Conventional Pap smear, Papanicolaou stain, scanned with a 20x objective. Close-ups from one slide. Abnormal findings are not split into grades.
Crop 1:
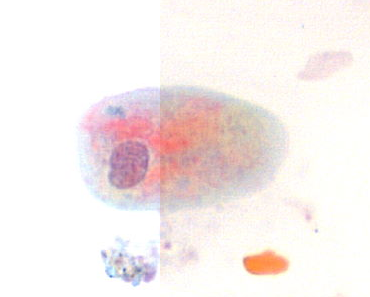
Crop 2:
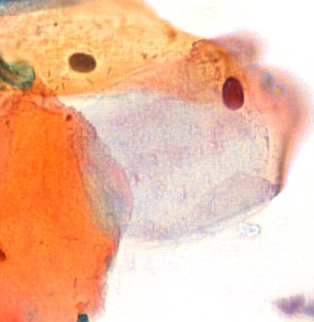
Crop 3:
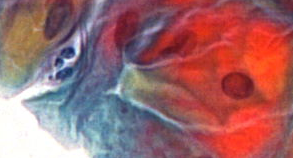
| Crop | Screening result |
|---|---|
| 1 | epithelial cell abnormality |
| 2 | no epithelial abnormality (NILM) |
| 3 | no epithelial abnormality (NILM) |